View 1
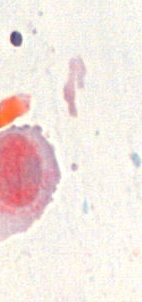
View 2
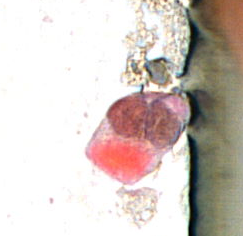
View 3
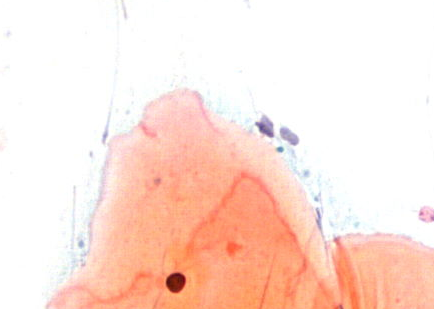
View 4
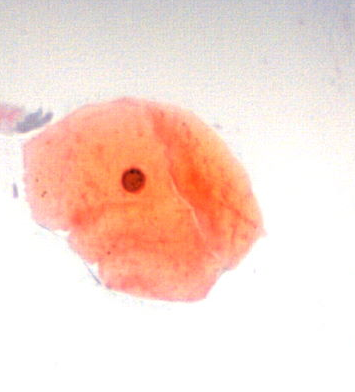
Papanicolaou-stained cervical smear.
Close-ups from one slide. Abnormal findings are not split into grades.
{"view_1": "abnormal cells (epithelial cell abnormality)", "view_2": "abnormal cells (epithelial cell abnormality)", "view_3": "normal cells (NILM)", "view_4": "normal cells (NILM)"}